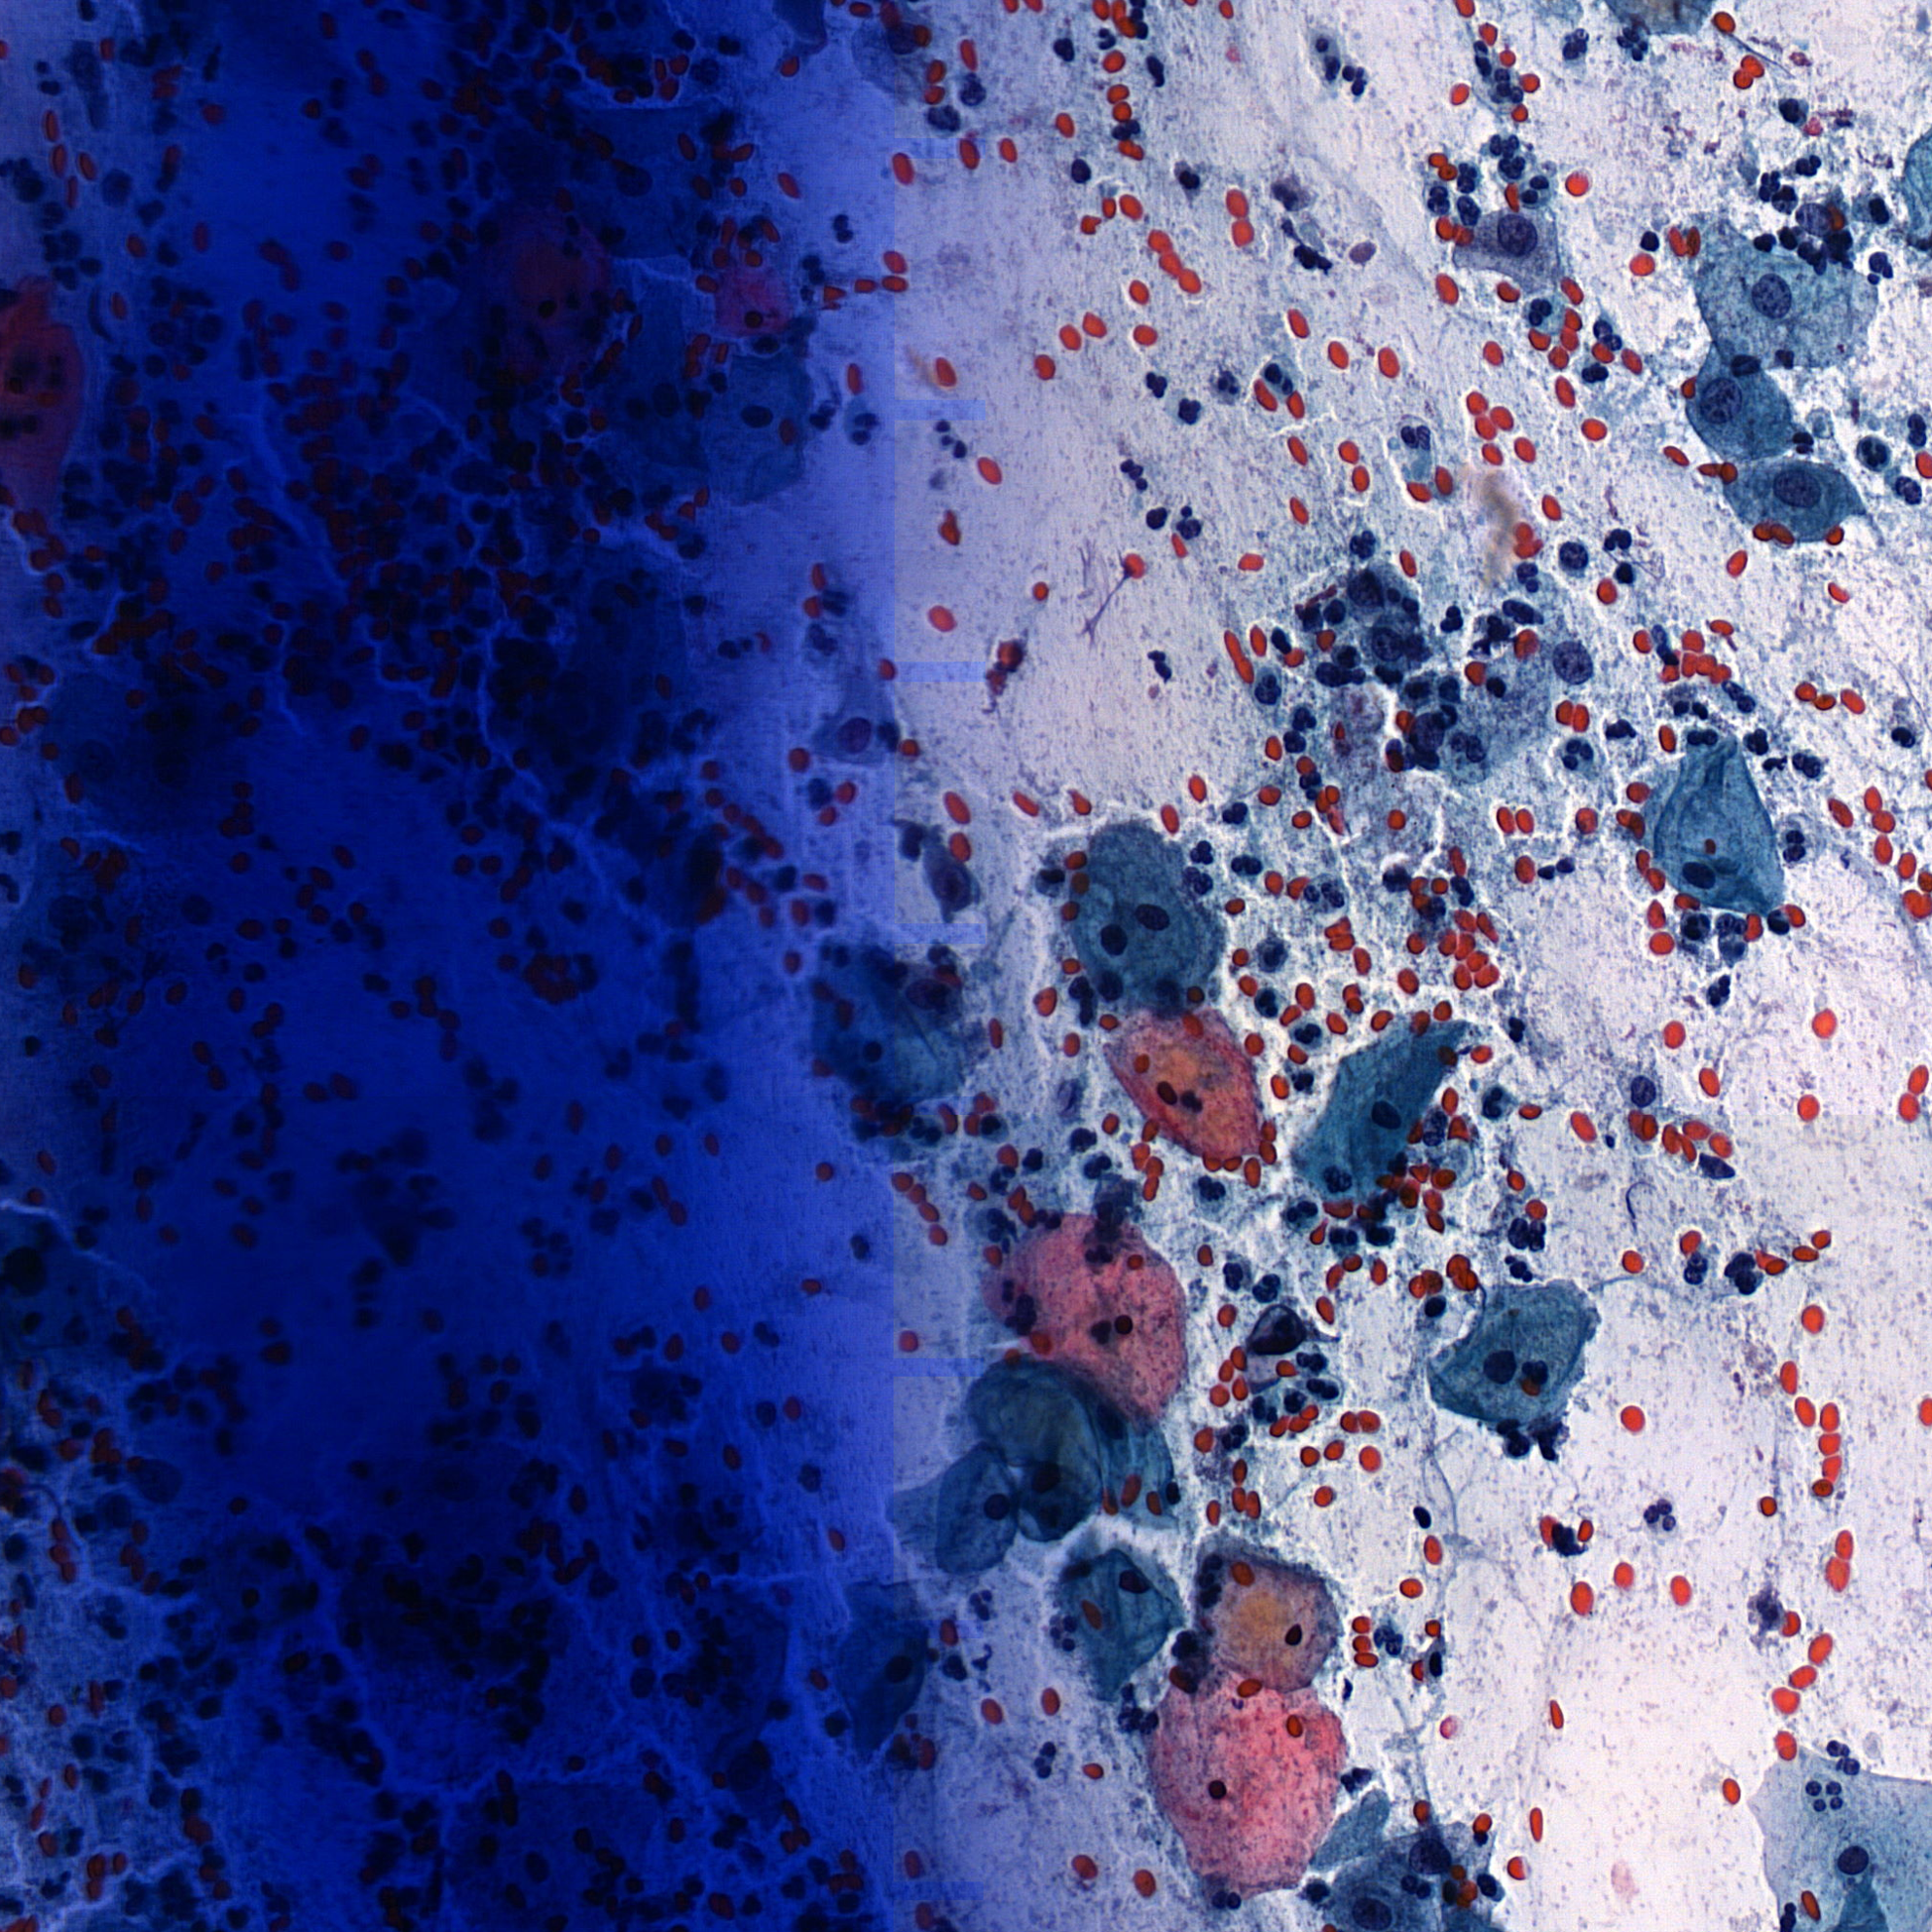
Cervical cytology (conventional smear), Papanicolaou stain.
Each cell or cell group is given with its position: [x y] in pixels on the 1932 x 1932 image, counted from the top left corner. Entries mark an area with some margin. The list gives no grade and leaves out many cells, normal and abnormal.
Epithelial cell abnormality: [1392 1908]
No epithelial abnormality (NILM): [1712 833]; [1162 995]; [1373 1128]; [1507 1359]; [1267 1698]; [1830 1839]
Unsuitable for assessment: [45 157]; [917 648]; [1849 650]; [36 875]; [420 875]; [378 1039]; [1640 1121]; [56 1346]; [407 1723]